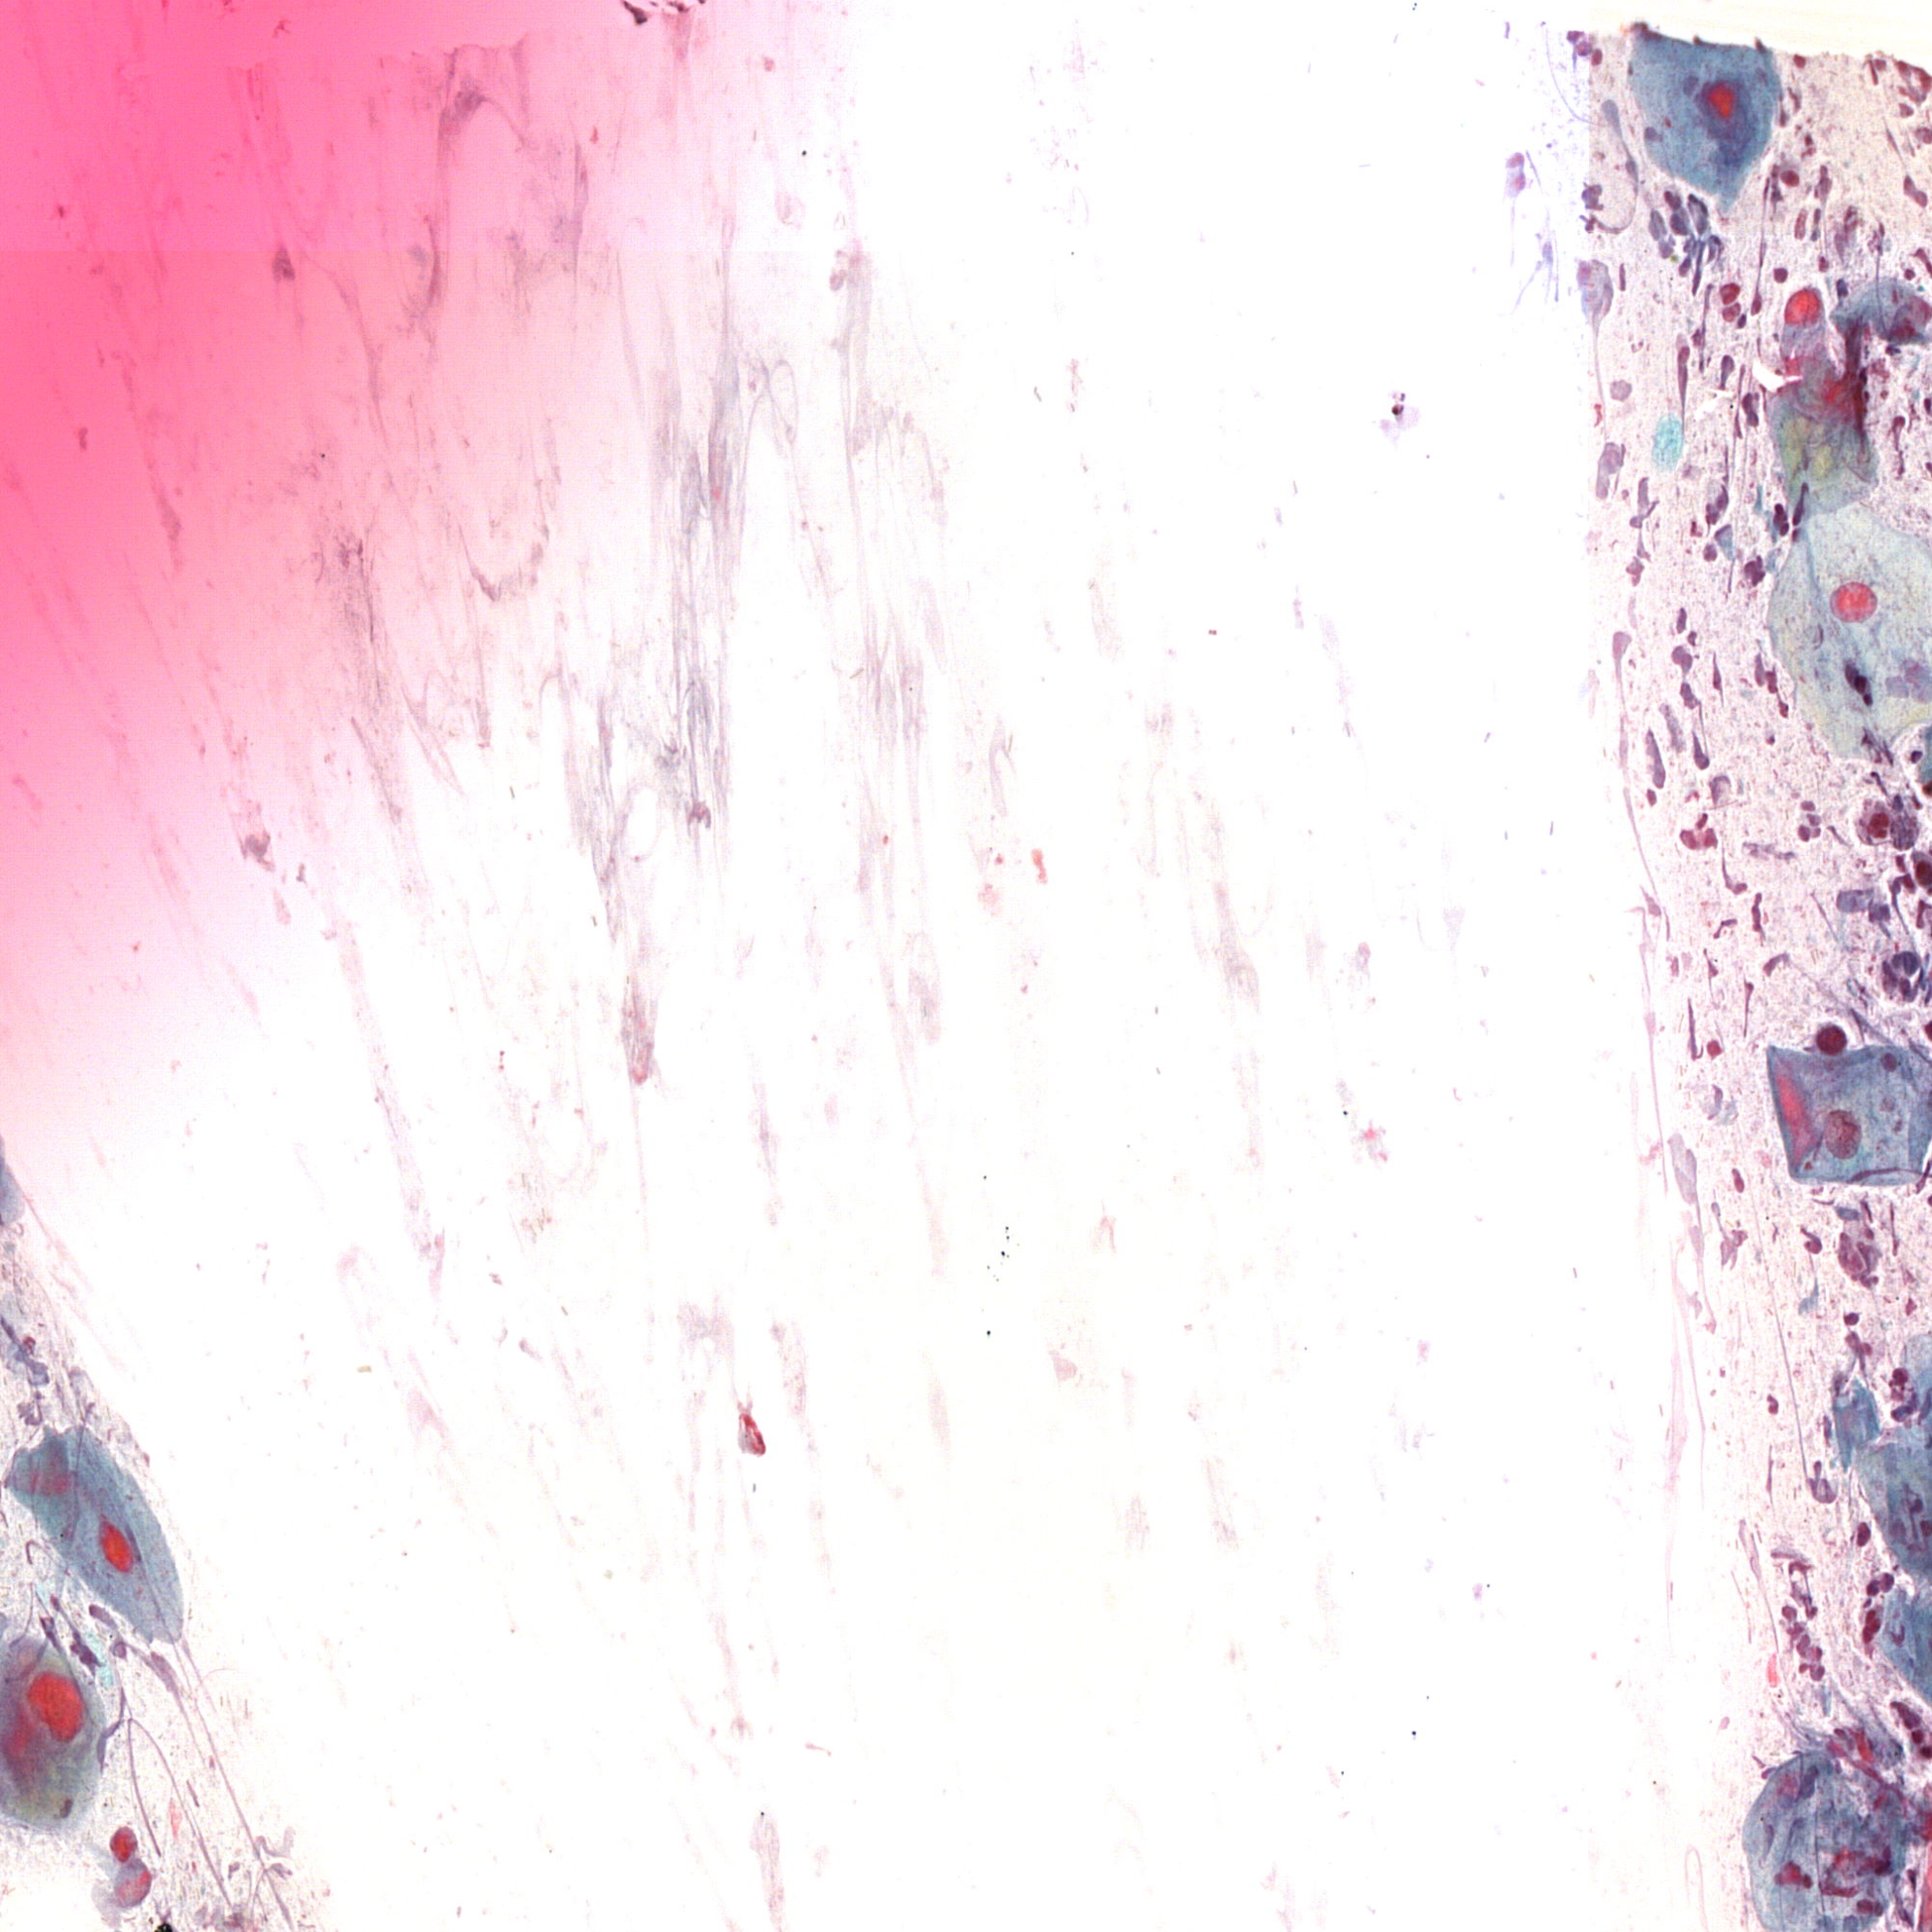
Digitized Pap smear, conventional preparation.
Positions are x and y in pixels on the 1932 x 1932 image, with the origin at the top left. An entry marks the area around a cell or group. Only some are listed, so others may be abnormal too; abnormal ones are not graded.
- x=1706, y=116: negative for intraepithelial lesion or malignancy (NILM)
- x=1841, y=1111: negative for intraepithelial lesion or malignancy (NILM)